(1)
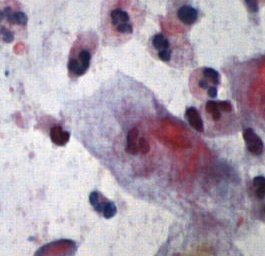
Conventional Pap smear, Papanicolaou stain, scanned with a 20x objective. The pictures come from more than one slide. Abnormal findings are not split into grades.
Seen here: unsuitable for assessment.
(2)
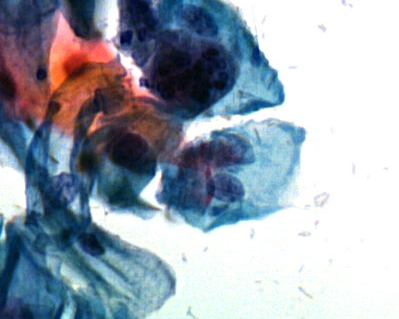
Read as abnormal epithelial cells.
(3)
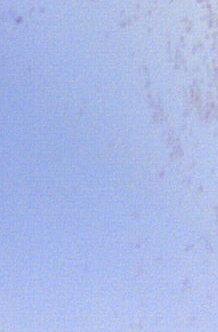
Classified as unsuitable for assessment.
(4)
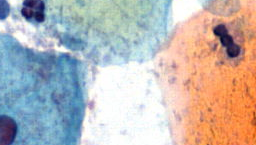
Read as unsuitable for assessment.
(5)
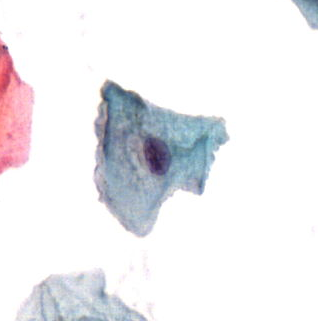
Classified as negative for intraepithelial lesion or malignancy (NILM).